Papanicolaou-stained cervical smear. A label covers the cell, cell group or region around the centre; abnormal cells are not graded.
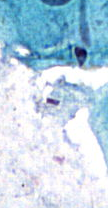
Screening result: unsuitable for assessment